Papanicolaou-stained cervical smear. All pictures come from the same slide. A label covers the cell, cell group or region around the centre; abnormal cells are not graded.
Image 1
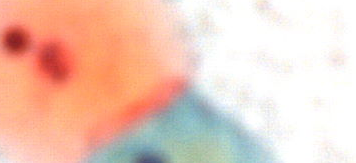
Screening result: not suitable for evaluation
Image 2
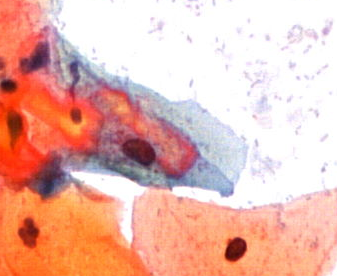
Screening result: no epithelial abnormality (NILM)
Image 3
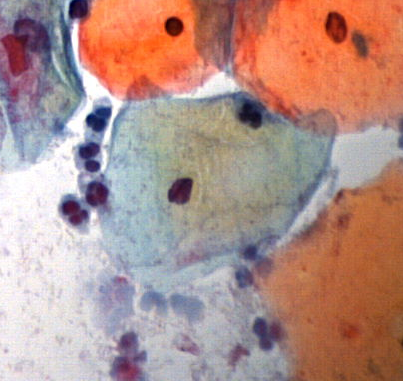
Screening result: no epithelial abnormality (NILM)
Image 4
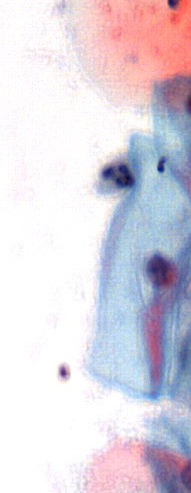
Screening result: not suitable for evaluation